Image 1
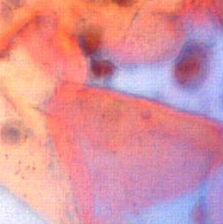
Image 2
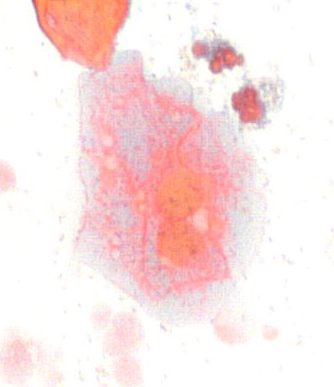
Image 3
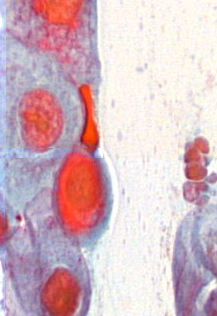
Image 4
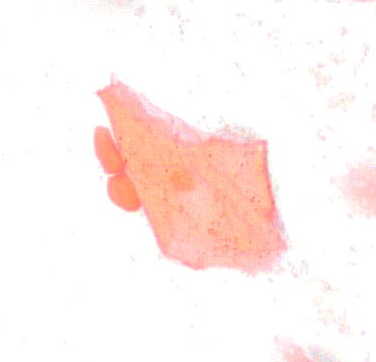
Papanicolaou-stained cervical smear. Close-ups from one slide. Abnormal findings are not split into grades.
Image 1: unsuitable for assessment
Image 2: unsuitable for assessment
Image 3: abnormal epithelial cells
Image 4: unsuitable for assessment